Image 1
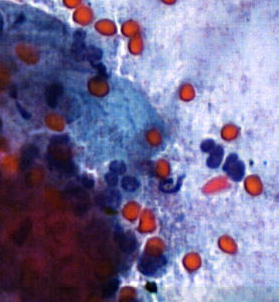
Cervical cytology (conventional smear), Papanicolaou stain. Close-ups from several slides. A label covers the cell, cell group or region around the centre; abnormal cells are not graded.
Screening result: not suitable for evaluation
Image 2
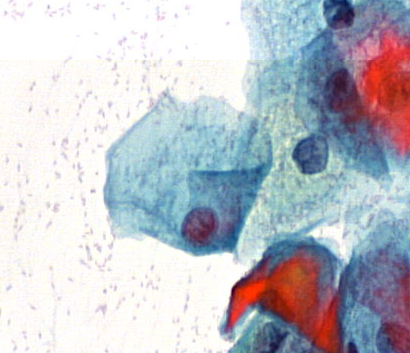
Screening result: normal, NILM
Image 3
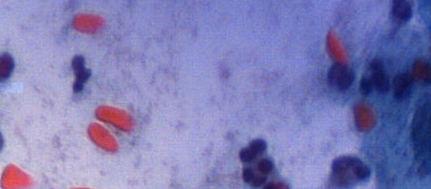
Screening result: not suitable for evaluation
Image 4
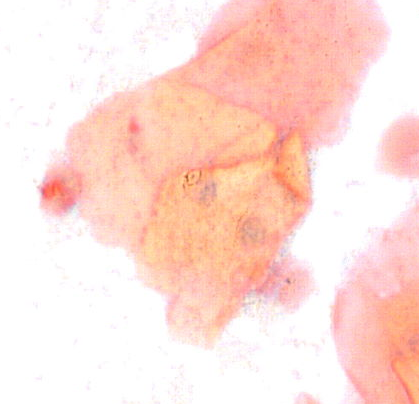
Screening result: not suitable for evaluation